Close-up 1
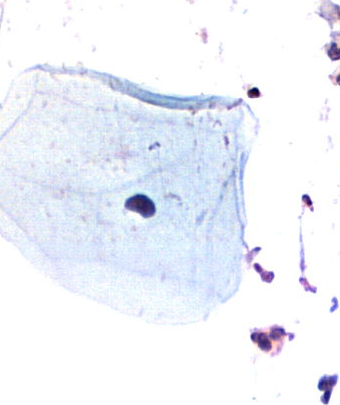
Papanicolaou-stained cervical smear.
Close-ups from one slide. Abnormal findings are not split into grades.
Interpretation: normal cells (NILM).
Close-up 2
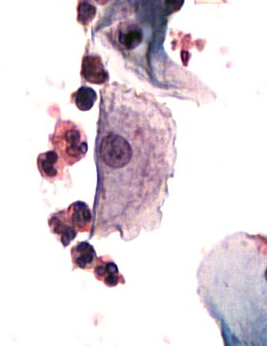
Seen here: normal cells (NILM).